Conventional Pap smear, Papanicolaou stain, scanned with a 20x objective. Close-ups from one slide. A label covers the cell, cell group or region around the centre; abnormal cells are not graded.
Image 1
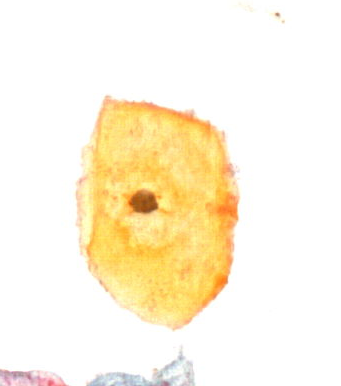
Seen here: normal, NILM.
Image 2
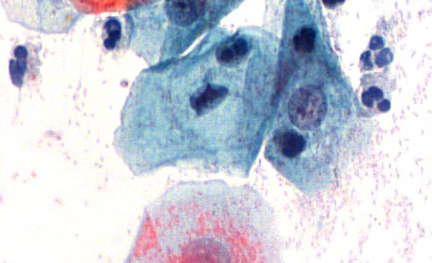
Read as normal, NILM.
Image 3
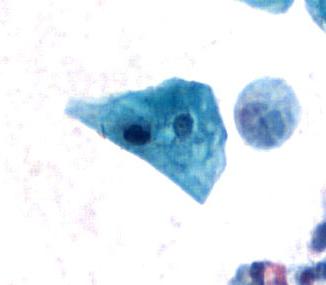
Interpretation: normal, NILM.
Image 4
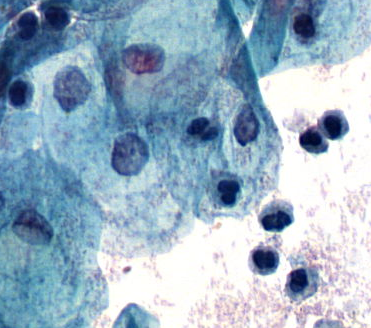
Classified as abnormal epithelial cells.
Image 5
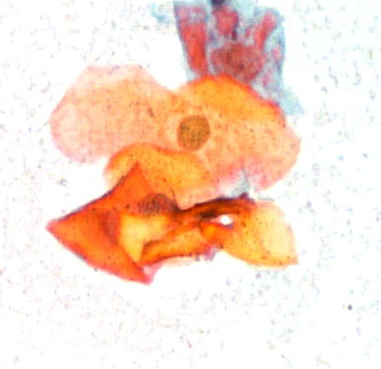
Normal, NILM.